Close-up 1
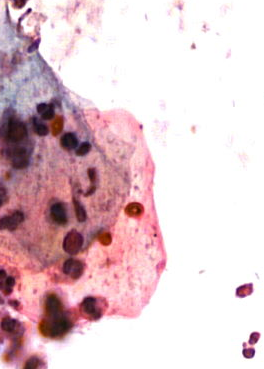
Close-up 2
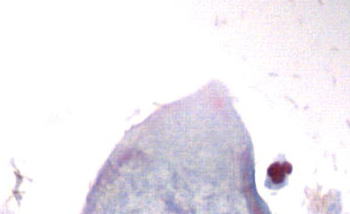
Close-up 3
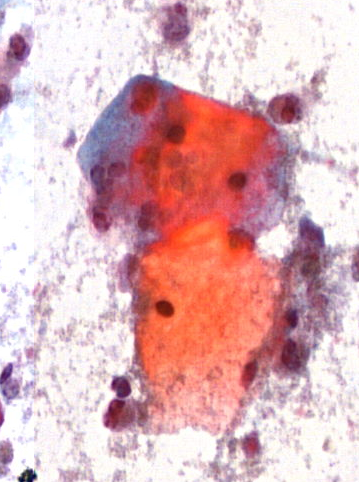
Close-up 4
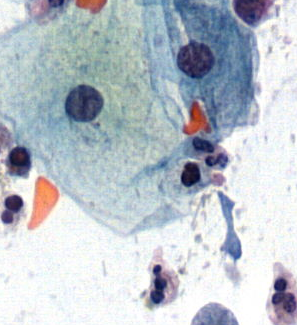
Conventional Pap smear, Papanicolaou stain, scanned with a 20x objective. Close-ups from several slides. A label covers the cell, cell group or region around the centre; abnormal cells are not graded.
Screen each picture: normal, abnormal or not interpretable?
Close-up 1: normal, NILM
Close-up 2: unsuitable for assessment
Close-up 3: normal, NILM
Close-up 4: normal, NILM